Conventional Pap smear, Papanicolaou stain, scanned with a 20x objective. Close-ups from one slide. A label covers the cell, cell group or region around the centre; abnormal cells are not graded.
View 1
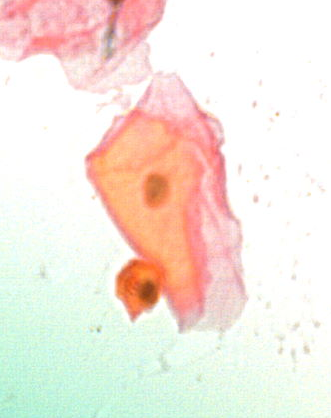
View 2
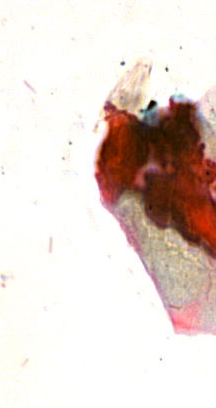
{"view_1": "not interpretable", "view_2": "not interpretable"}